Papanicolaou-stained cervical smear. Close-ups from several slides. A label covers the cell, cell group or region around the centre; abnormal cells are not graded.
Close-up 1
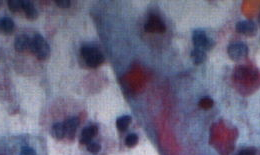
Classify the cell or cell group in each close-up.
Classified as unsuitable for assessment.
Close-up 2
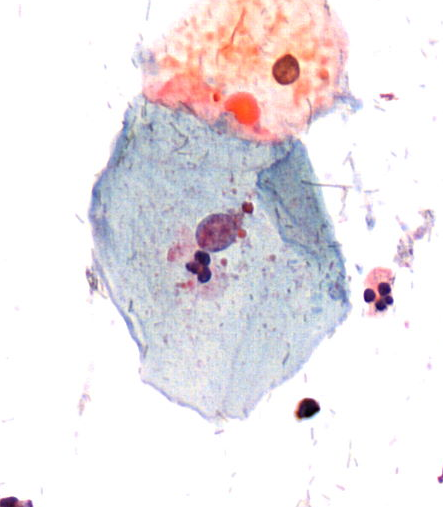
No epithelial abnormality (NILM).
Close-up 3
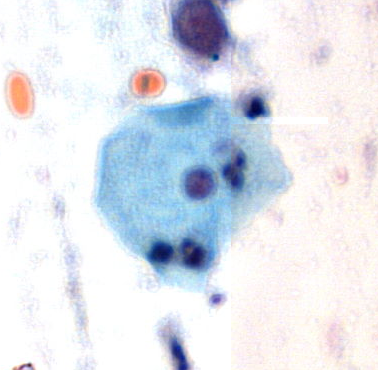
Classified as unsuitable for assessment.
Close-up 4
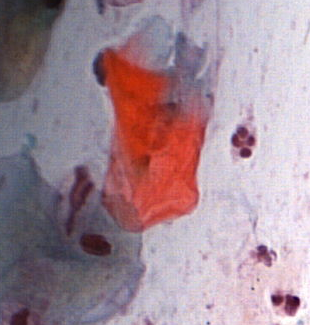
Seen here: no epithelial abnormality (NILM).
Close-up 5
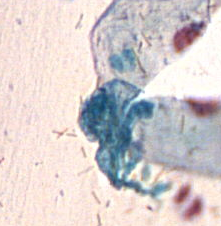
Classified as unsuitable for assessment.
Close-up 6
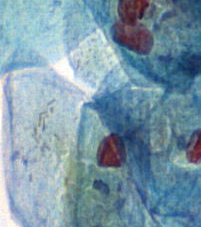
Classified as no epithelial abnormality (NILM).